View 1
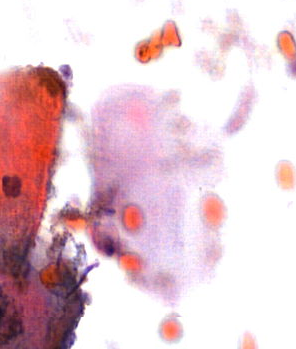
Digitized Pap smear, conventional preparation.
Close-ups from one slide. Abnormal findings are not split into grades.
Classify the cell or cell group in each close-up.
Classified as not suitable for evaluation.
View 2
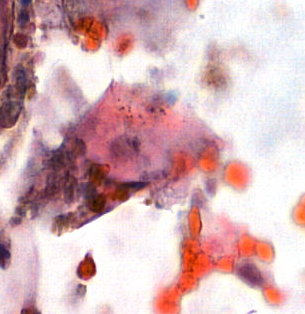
Interpretation: not suitable for evaluation.
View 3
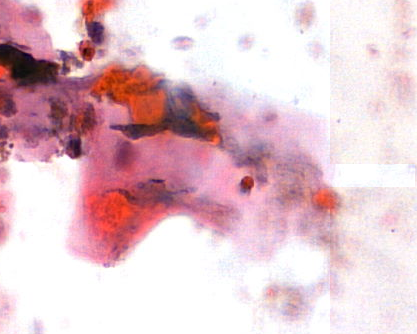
Classified as not suitable for evaluation.
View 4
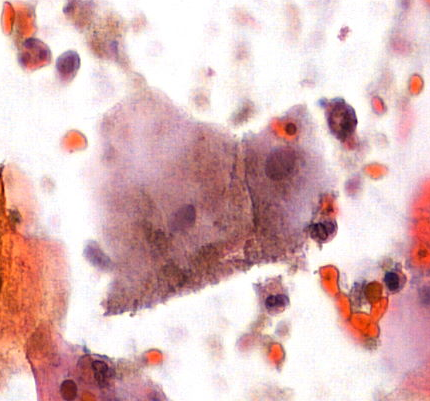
Classified as not suitable for evaluation.